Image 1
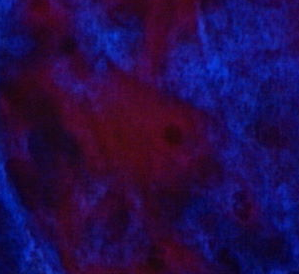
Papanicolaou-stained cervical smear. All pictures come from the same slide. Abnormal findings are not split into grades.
Classified as unsuitable for assessment.
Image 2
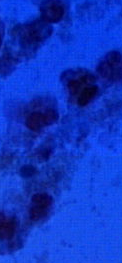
Seen here: unsuitable for assessment.
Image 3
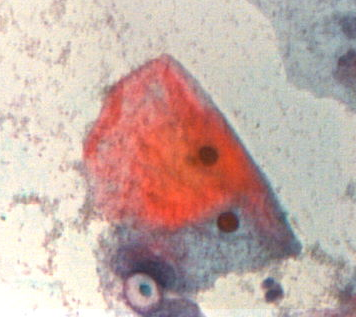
Read as normal, NILM.
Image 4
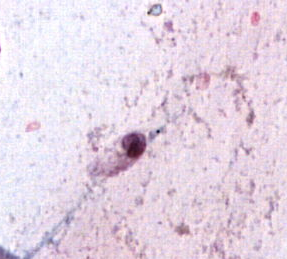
Interpretation: unsuitable for assessment.